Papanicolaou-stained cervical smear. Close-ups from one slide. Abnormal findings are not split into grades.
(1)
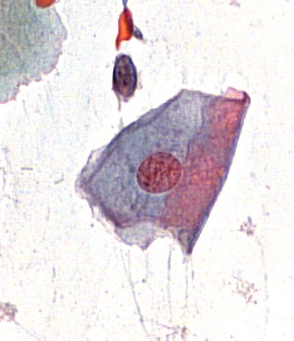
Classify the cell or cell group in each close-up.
Interpretation: abnormal cells (epithelial cell abnormality).
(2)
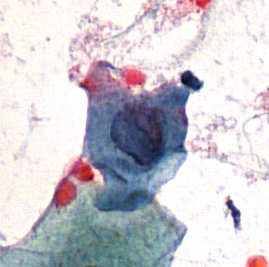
Read as abnormal cells (epithelial cell abnormality).
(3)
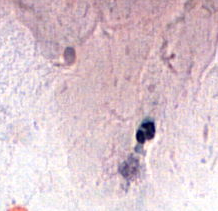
Seen here: not interpretable.
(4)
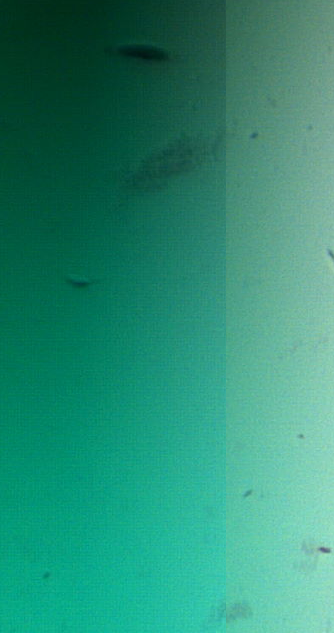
Seen here: not interpretable.
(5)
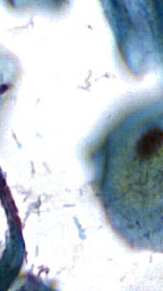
Not interpretable.